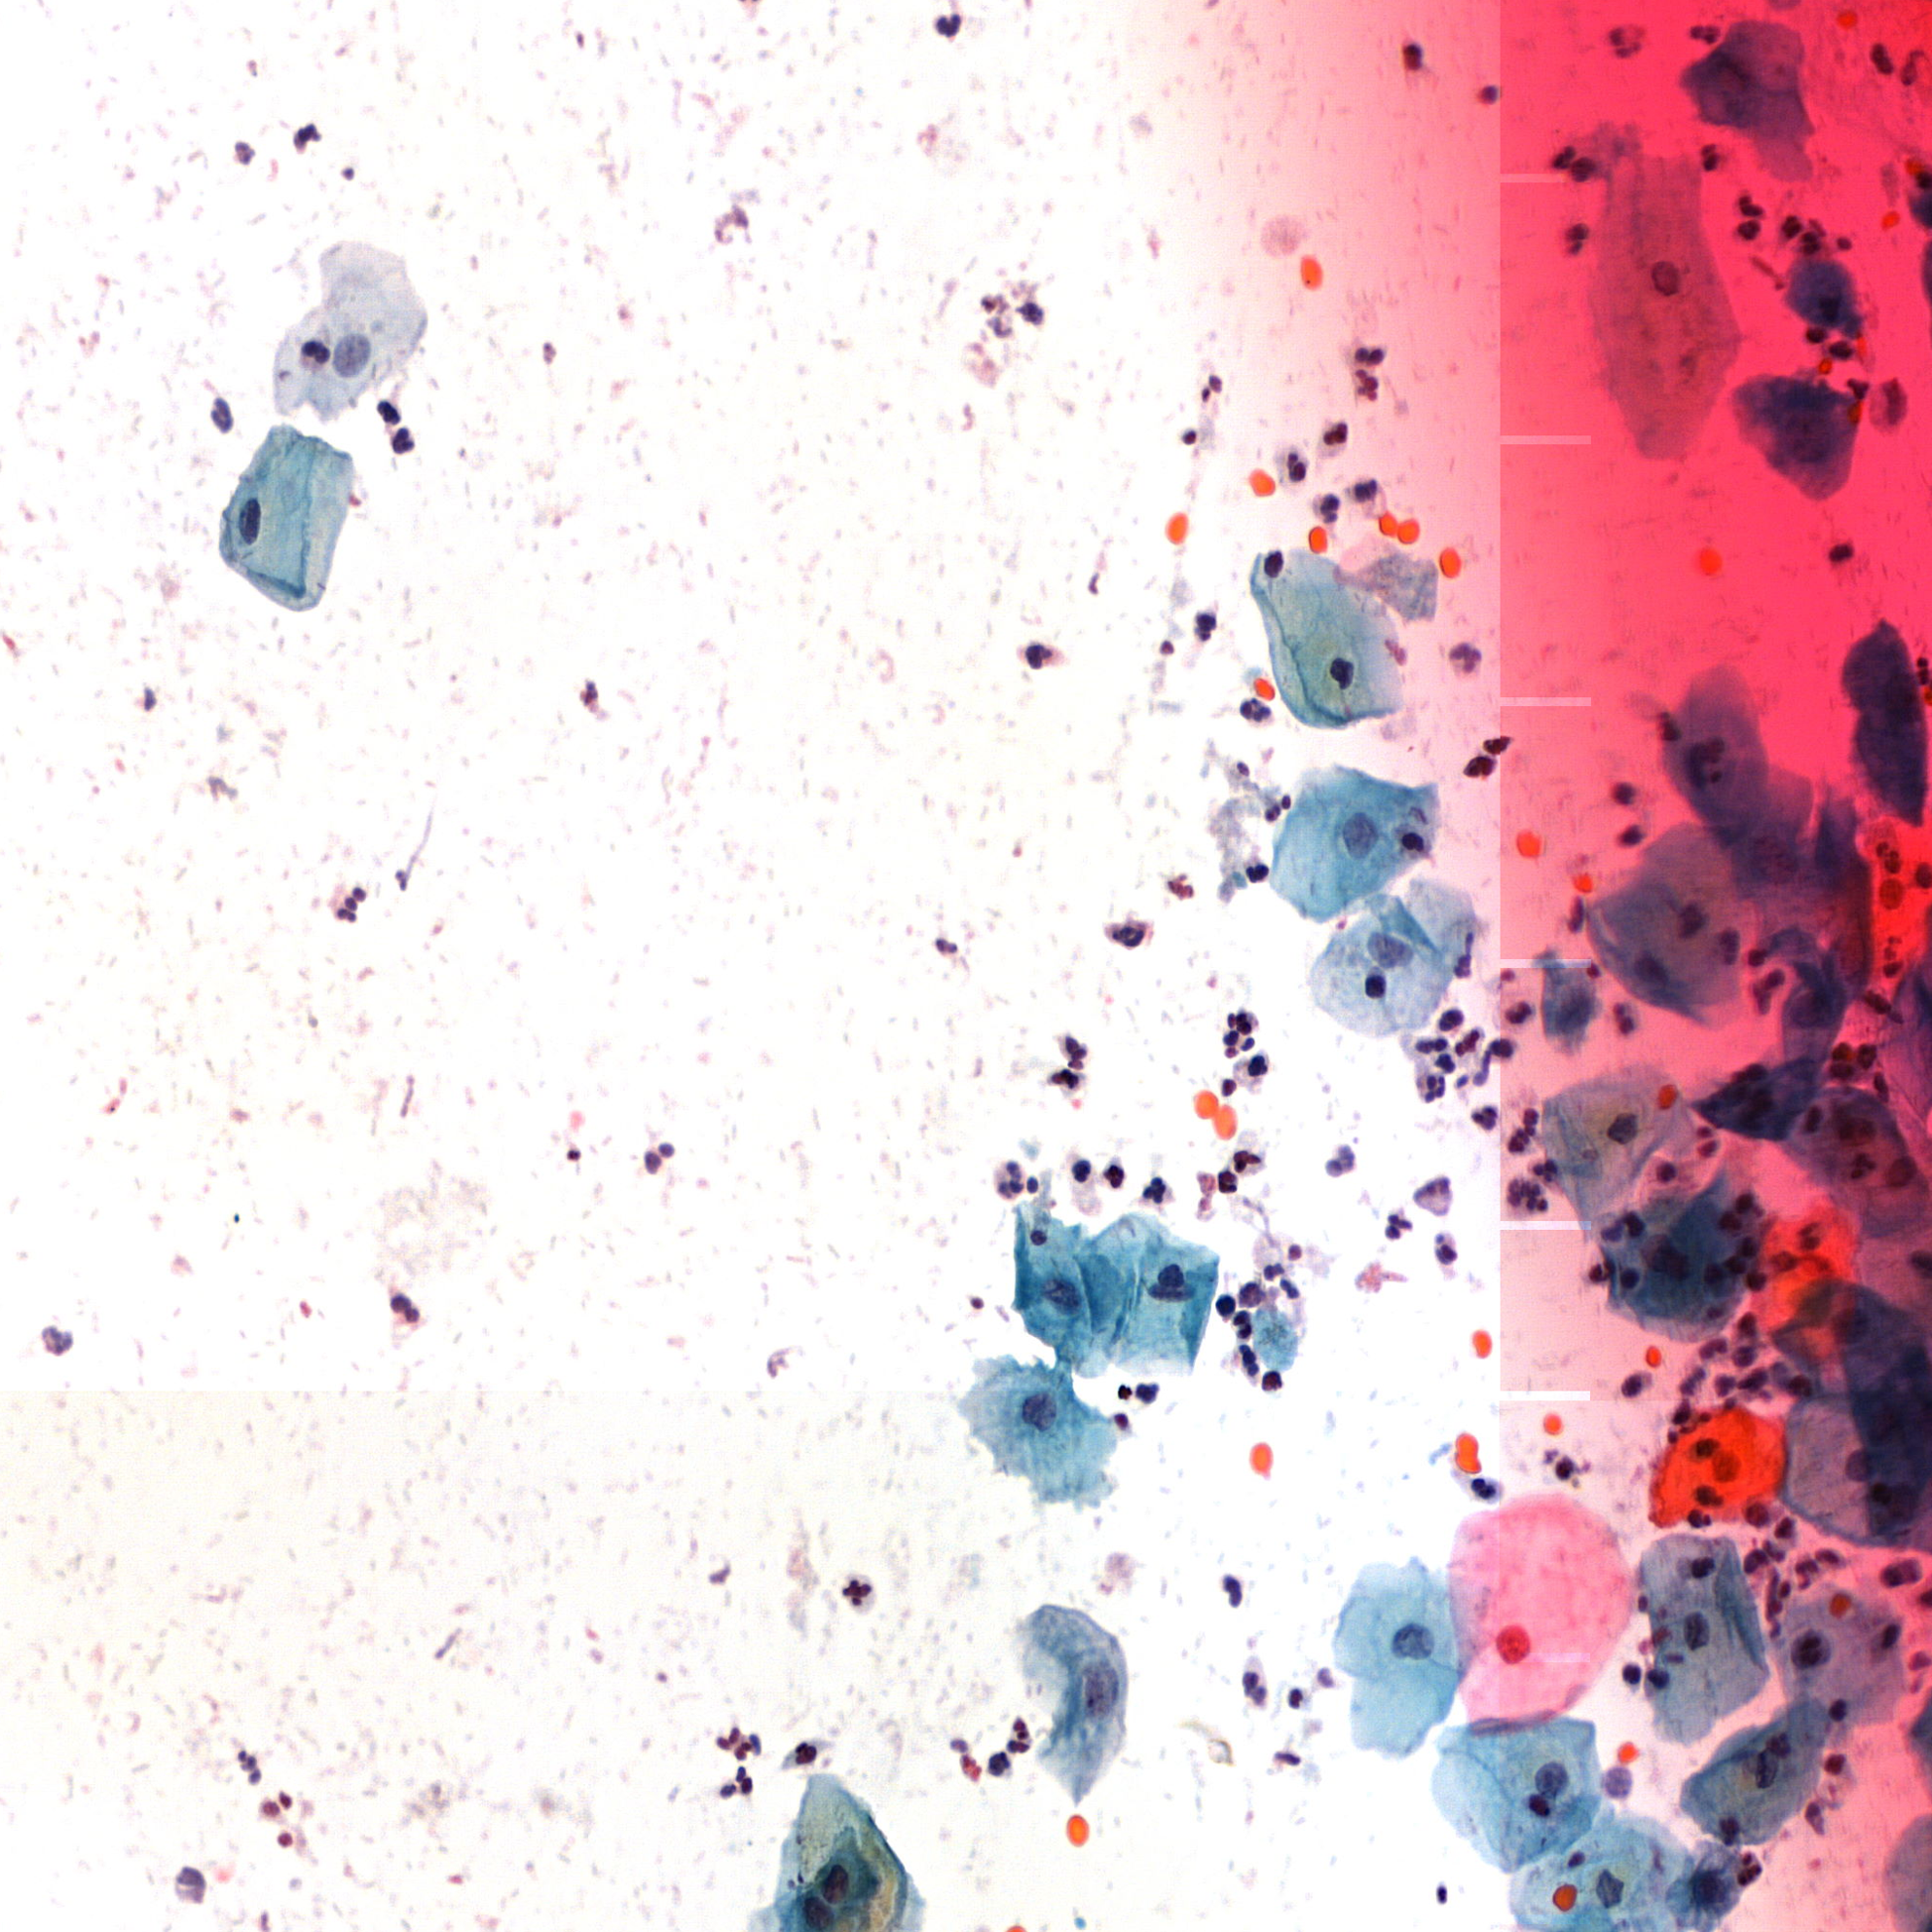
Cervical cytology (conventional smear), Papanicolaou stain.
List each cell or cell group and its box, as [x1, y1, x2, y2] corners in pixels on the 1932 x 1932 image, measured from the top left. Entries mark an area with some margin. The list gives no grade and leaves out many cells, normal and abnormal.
1. No epithelial abnormality (NILM): [1179, 676, 1528, 1003]
2. Epithelial cell abnormality: [1226, 806, 1559, 1119]